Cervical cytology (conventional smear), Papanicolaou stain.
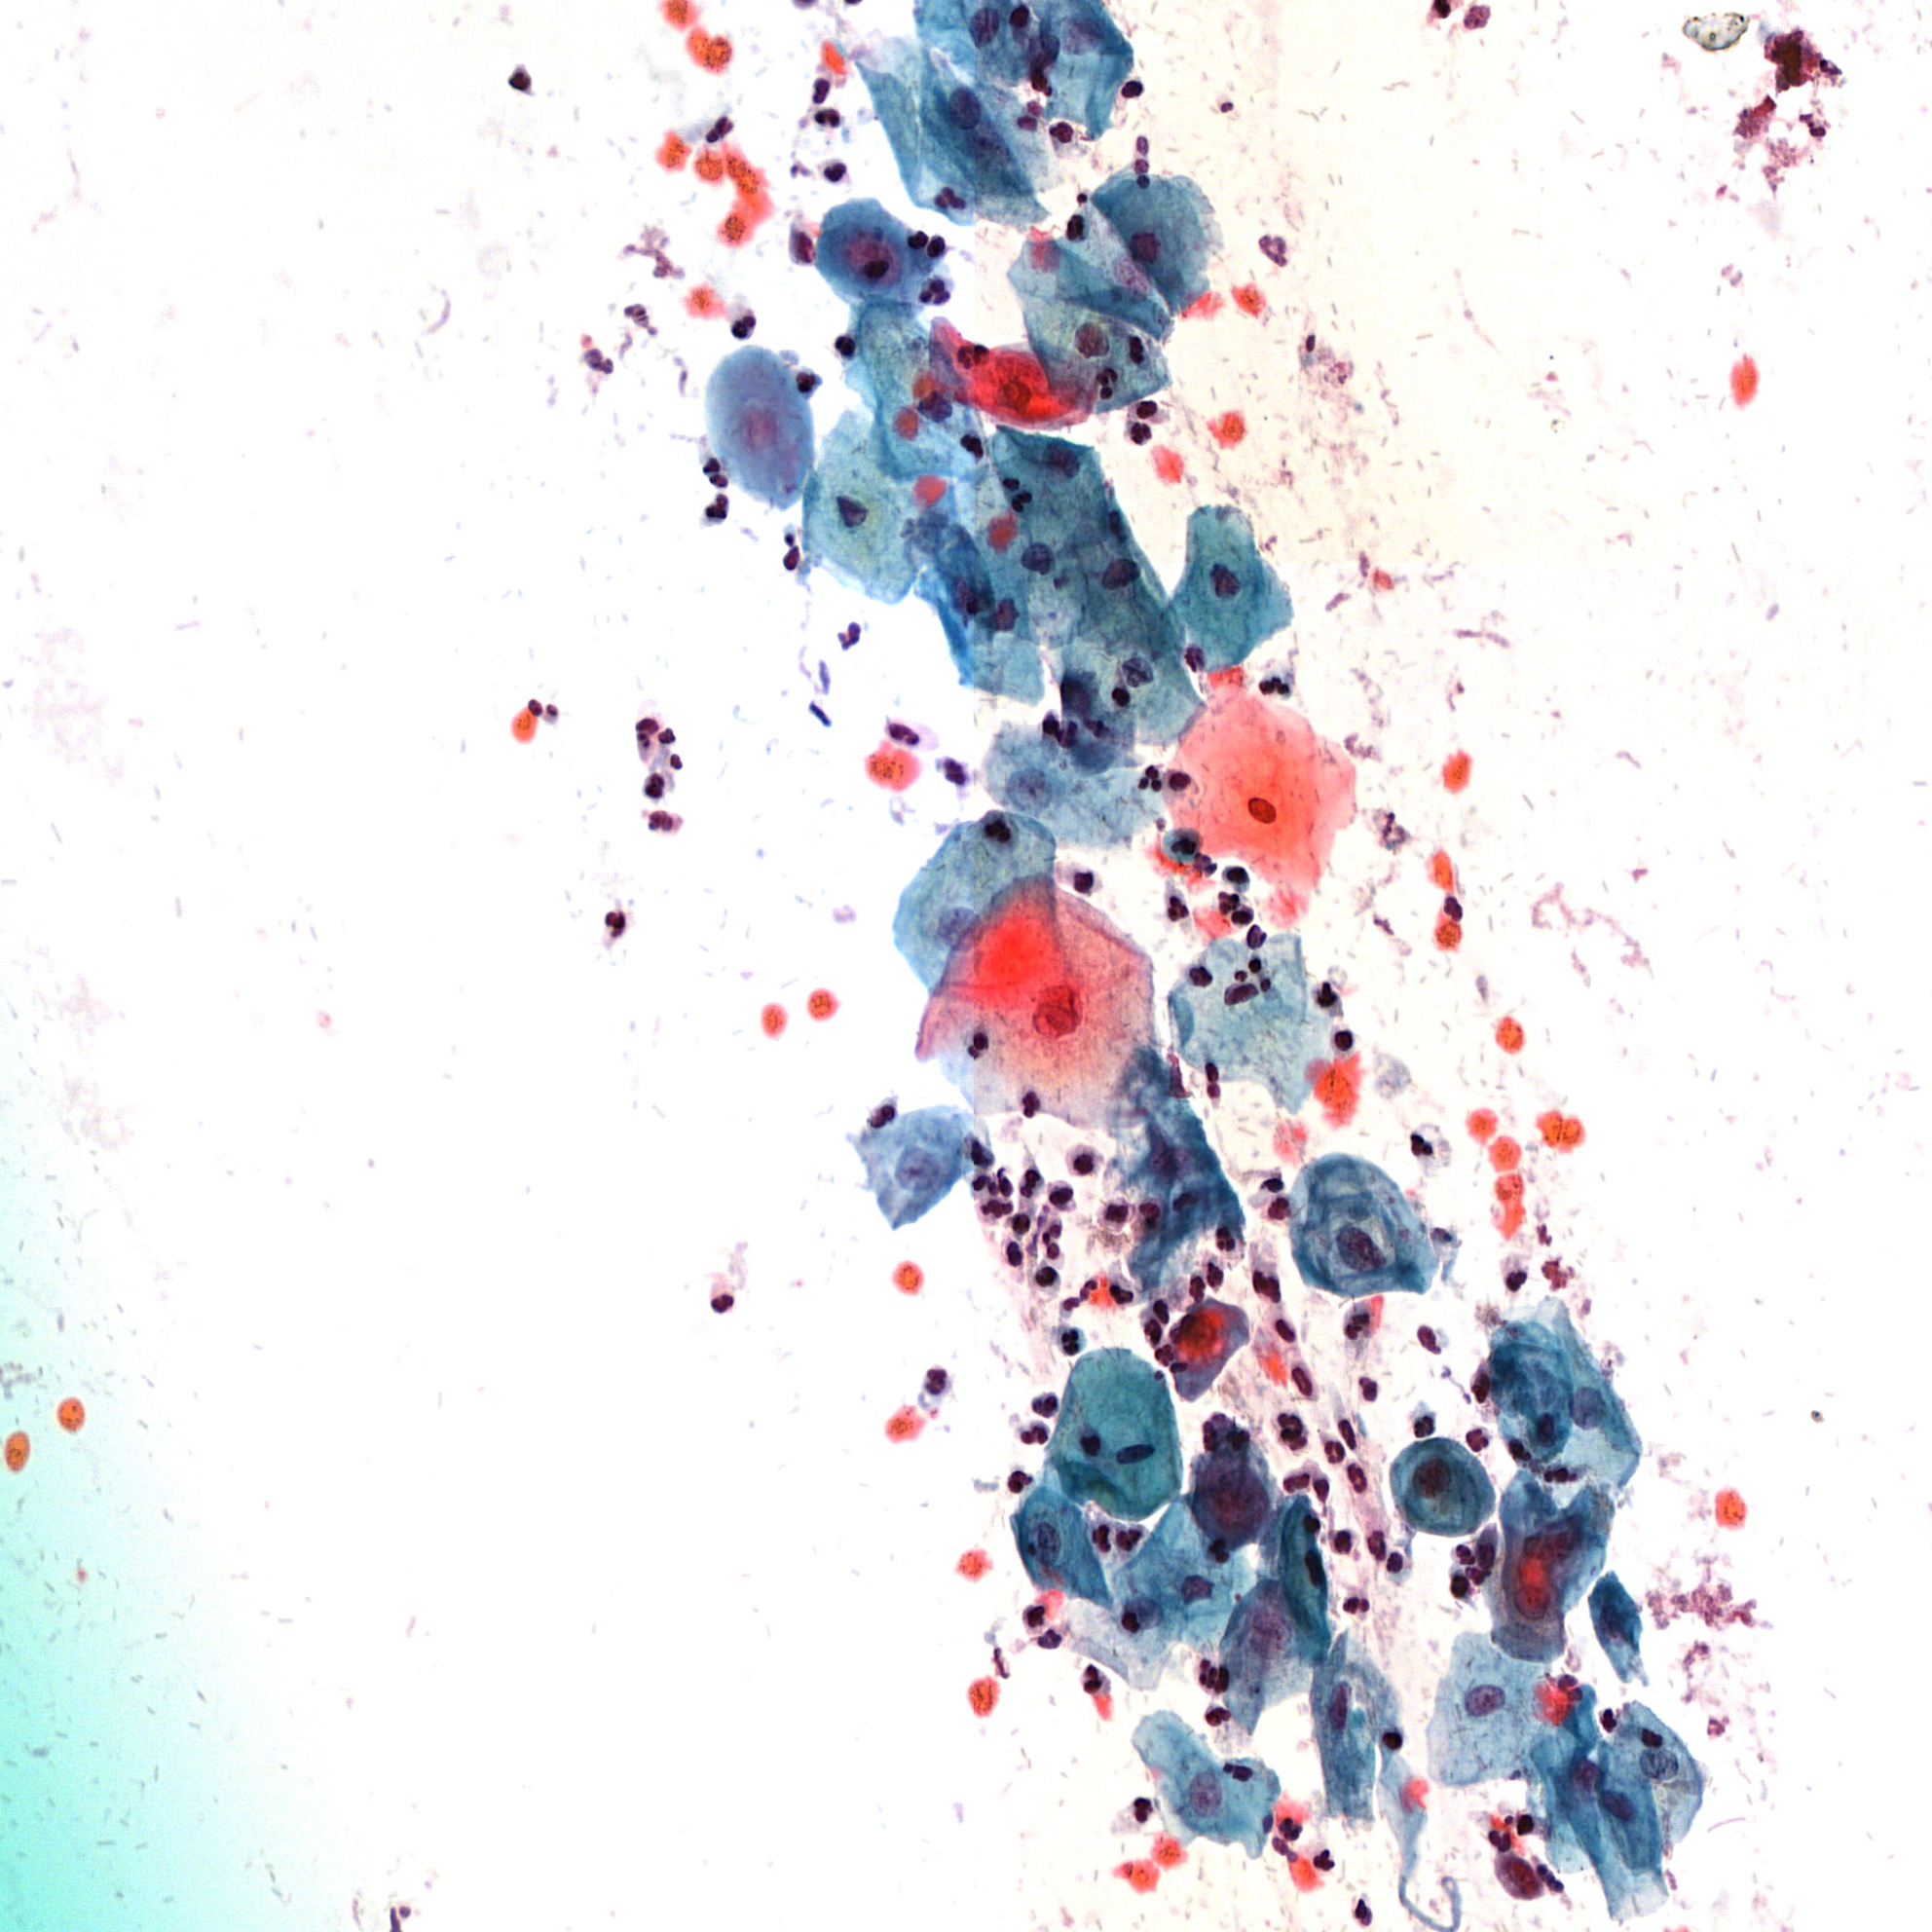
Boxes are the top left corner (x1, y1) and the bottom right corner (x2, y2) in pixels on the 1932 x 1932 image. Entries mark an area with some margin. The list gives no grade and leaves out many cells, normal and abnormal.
- x1=775, y1=0, x2=1227, y2=312: epithelial cell abnormality
- x1=926, y1=83, x2=1304, y2=508: negative for intraepithelial lesion or malignancy (NILM)
- x1=1200, y1=1065, x2=1541, y2=1393: epithelial cell abnormality